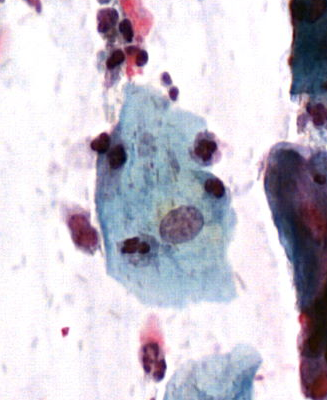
Papanicolaou-stained cervical smear.
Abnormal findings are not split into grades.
Interpretation: negative for intraepithelial lesion or malignancy (NILM).